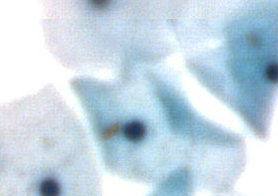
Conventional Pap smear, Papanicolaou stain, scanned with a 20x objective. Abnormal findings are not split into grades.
Read as no epithelial abnormality (NILM).